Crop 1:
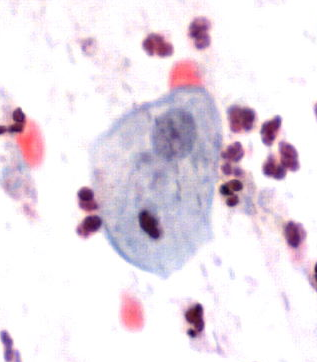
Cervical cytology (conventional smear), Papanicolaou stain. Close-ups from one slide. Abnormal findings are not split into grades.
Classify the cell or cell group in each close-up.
Read as negative for intraepithelial lesion or malignancy (NILM).
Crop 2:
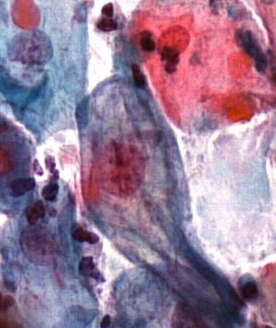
Seen here: abnormal epithelial cells.
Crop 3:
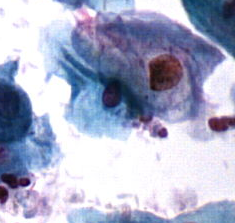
Interpretation: negative for intraepithelial lesion or malignancy (NILM).
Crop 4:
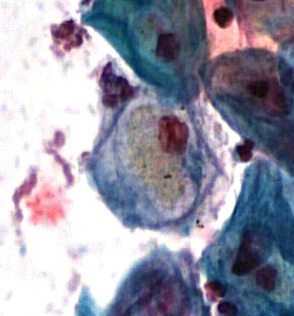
Abnormal epithelial cells.
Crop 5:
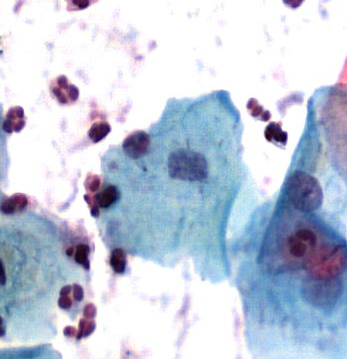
Classified as negative for intraepithelial lesion or malignancy (NILM).
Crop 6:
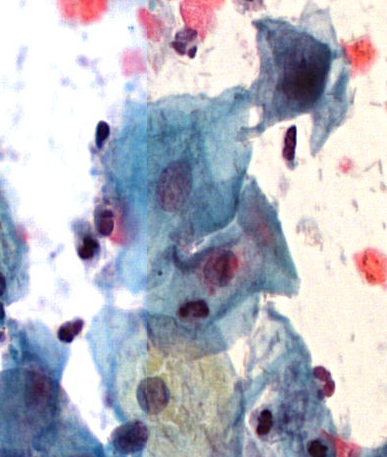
Classified as negative for intraepithelial lesion or malignancy (NILM).